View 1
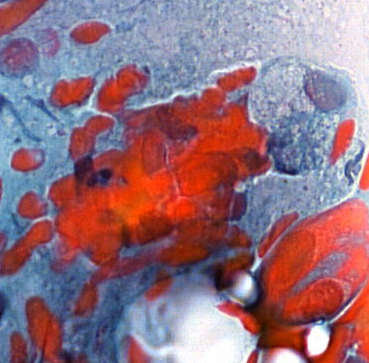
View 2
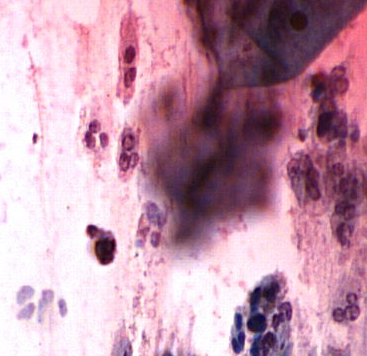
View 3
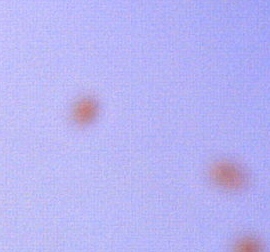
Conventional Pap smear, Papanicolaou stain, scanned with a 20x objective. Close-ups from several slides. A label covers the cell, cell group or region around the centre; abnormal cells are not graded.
View 1: normal, NILM
View 2: unsuitable for assessment
View 3: unsuitable for assessment